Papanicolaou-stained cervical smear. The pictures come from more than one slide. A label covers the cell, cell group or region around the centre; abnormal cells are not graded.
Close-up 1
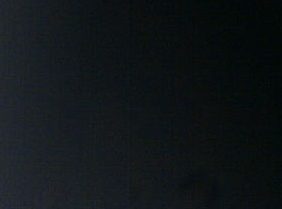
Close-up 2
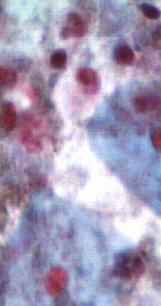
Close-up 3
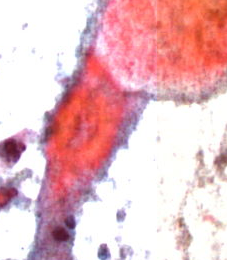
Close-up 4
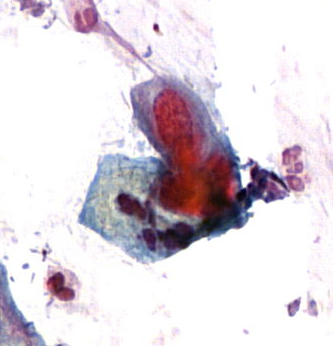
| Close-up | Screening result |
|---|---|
| 1 | unsuitable for assessment |
| 2 | unsuitable for assessment |
| 3 | unsuitable for assessment |
| 4 | normal cells (NILM) |